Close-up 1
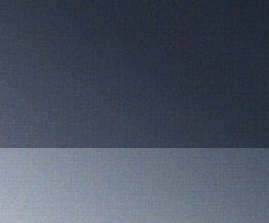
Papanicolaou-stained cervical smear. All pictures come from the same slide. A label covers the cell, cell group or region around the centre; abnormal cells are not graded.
Seen here: unsuitable for assessment.
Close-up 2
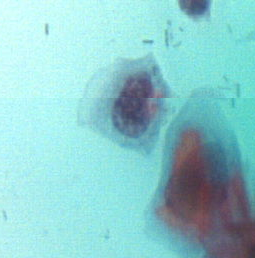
Read as abnormal cells (epithelial cell abnormality).